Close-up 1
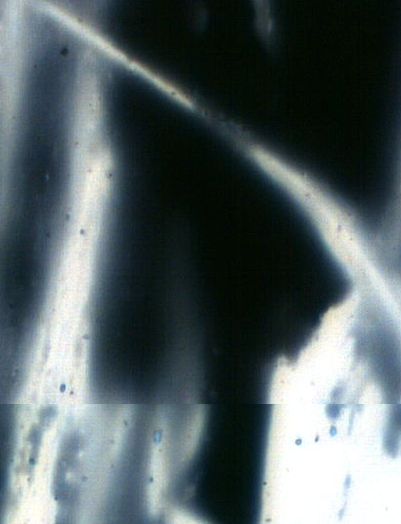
Digitized Pap smear, conventional preparation.
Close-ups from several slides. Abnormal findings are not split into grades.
Seen here: not interpretable.
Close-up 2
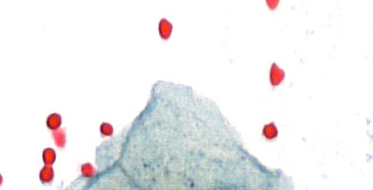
Read as not interpretable.
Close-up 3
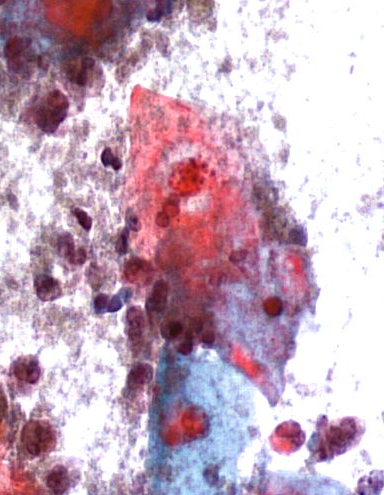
Classified as not interpretable.
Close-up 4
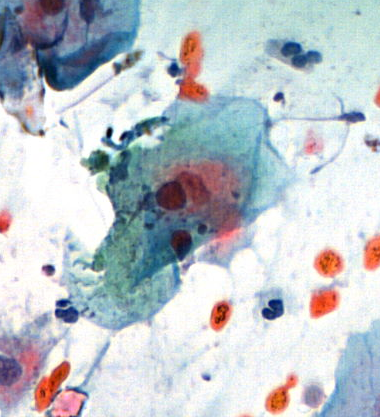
Classified as normal cells (NILM).